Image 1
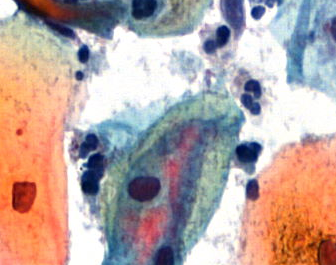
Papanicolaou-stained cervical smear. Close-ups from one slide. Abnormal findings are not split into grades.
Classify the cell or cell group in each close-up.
Read as normal, NILM.
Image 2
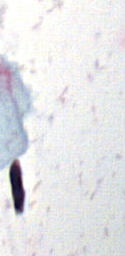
Not suitable for evaluation.
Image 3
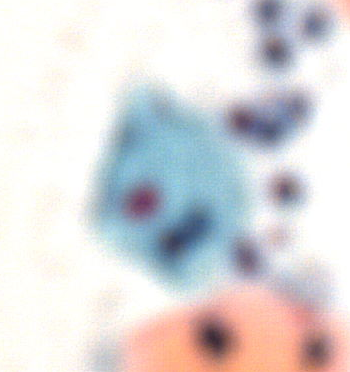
Read as not suitable for evaluation.
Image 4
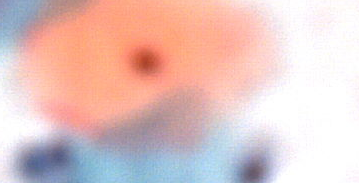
Classified as not suitable for evaluation.